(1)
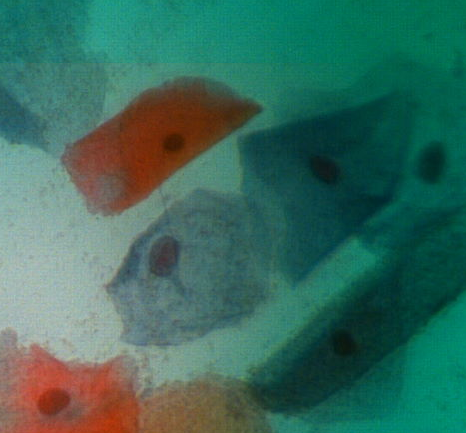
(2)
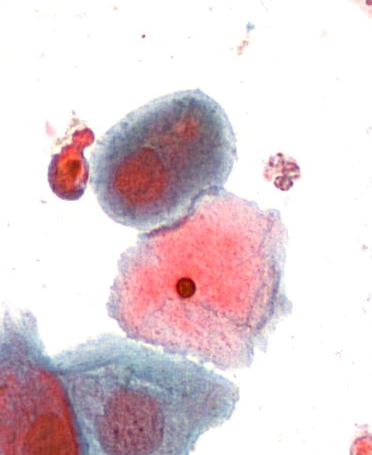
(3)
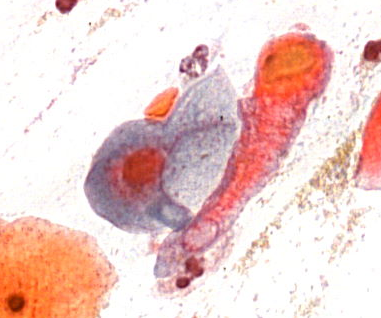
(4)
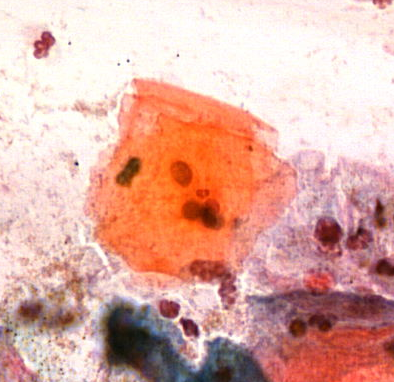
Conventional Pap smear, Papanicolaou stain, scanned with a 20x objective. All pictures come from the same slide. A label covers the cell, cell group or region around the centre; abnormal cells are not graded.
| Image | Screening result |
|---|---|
| 1 | negative for intraepithelial lesion or malignancy (NILM) |
| 2 | abnormal epithelial cells |
| 3 | negative for intraepithelial lesion or malignancy (NILM) |
| 4 | negative for intraepithelial lesion or malignancy (NILM) |